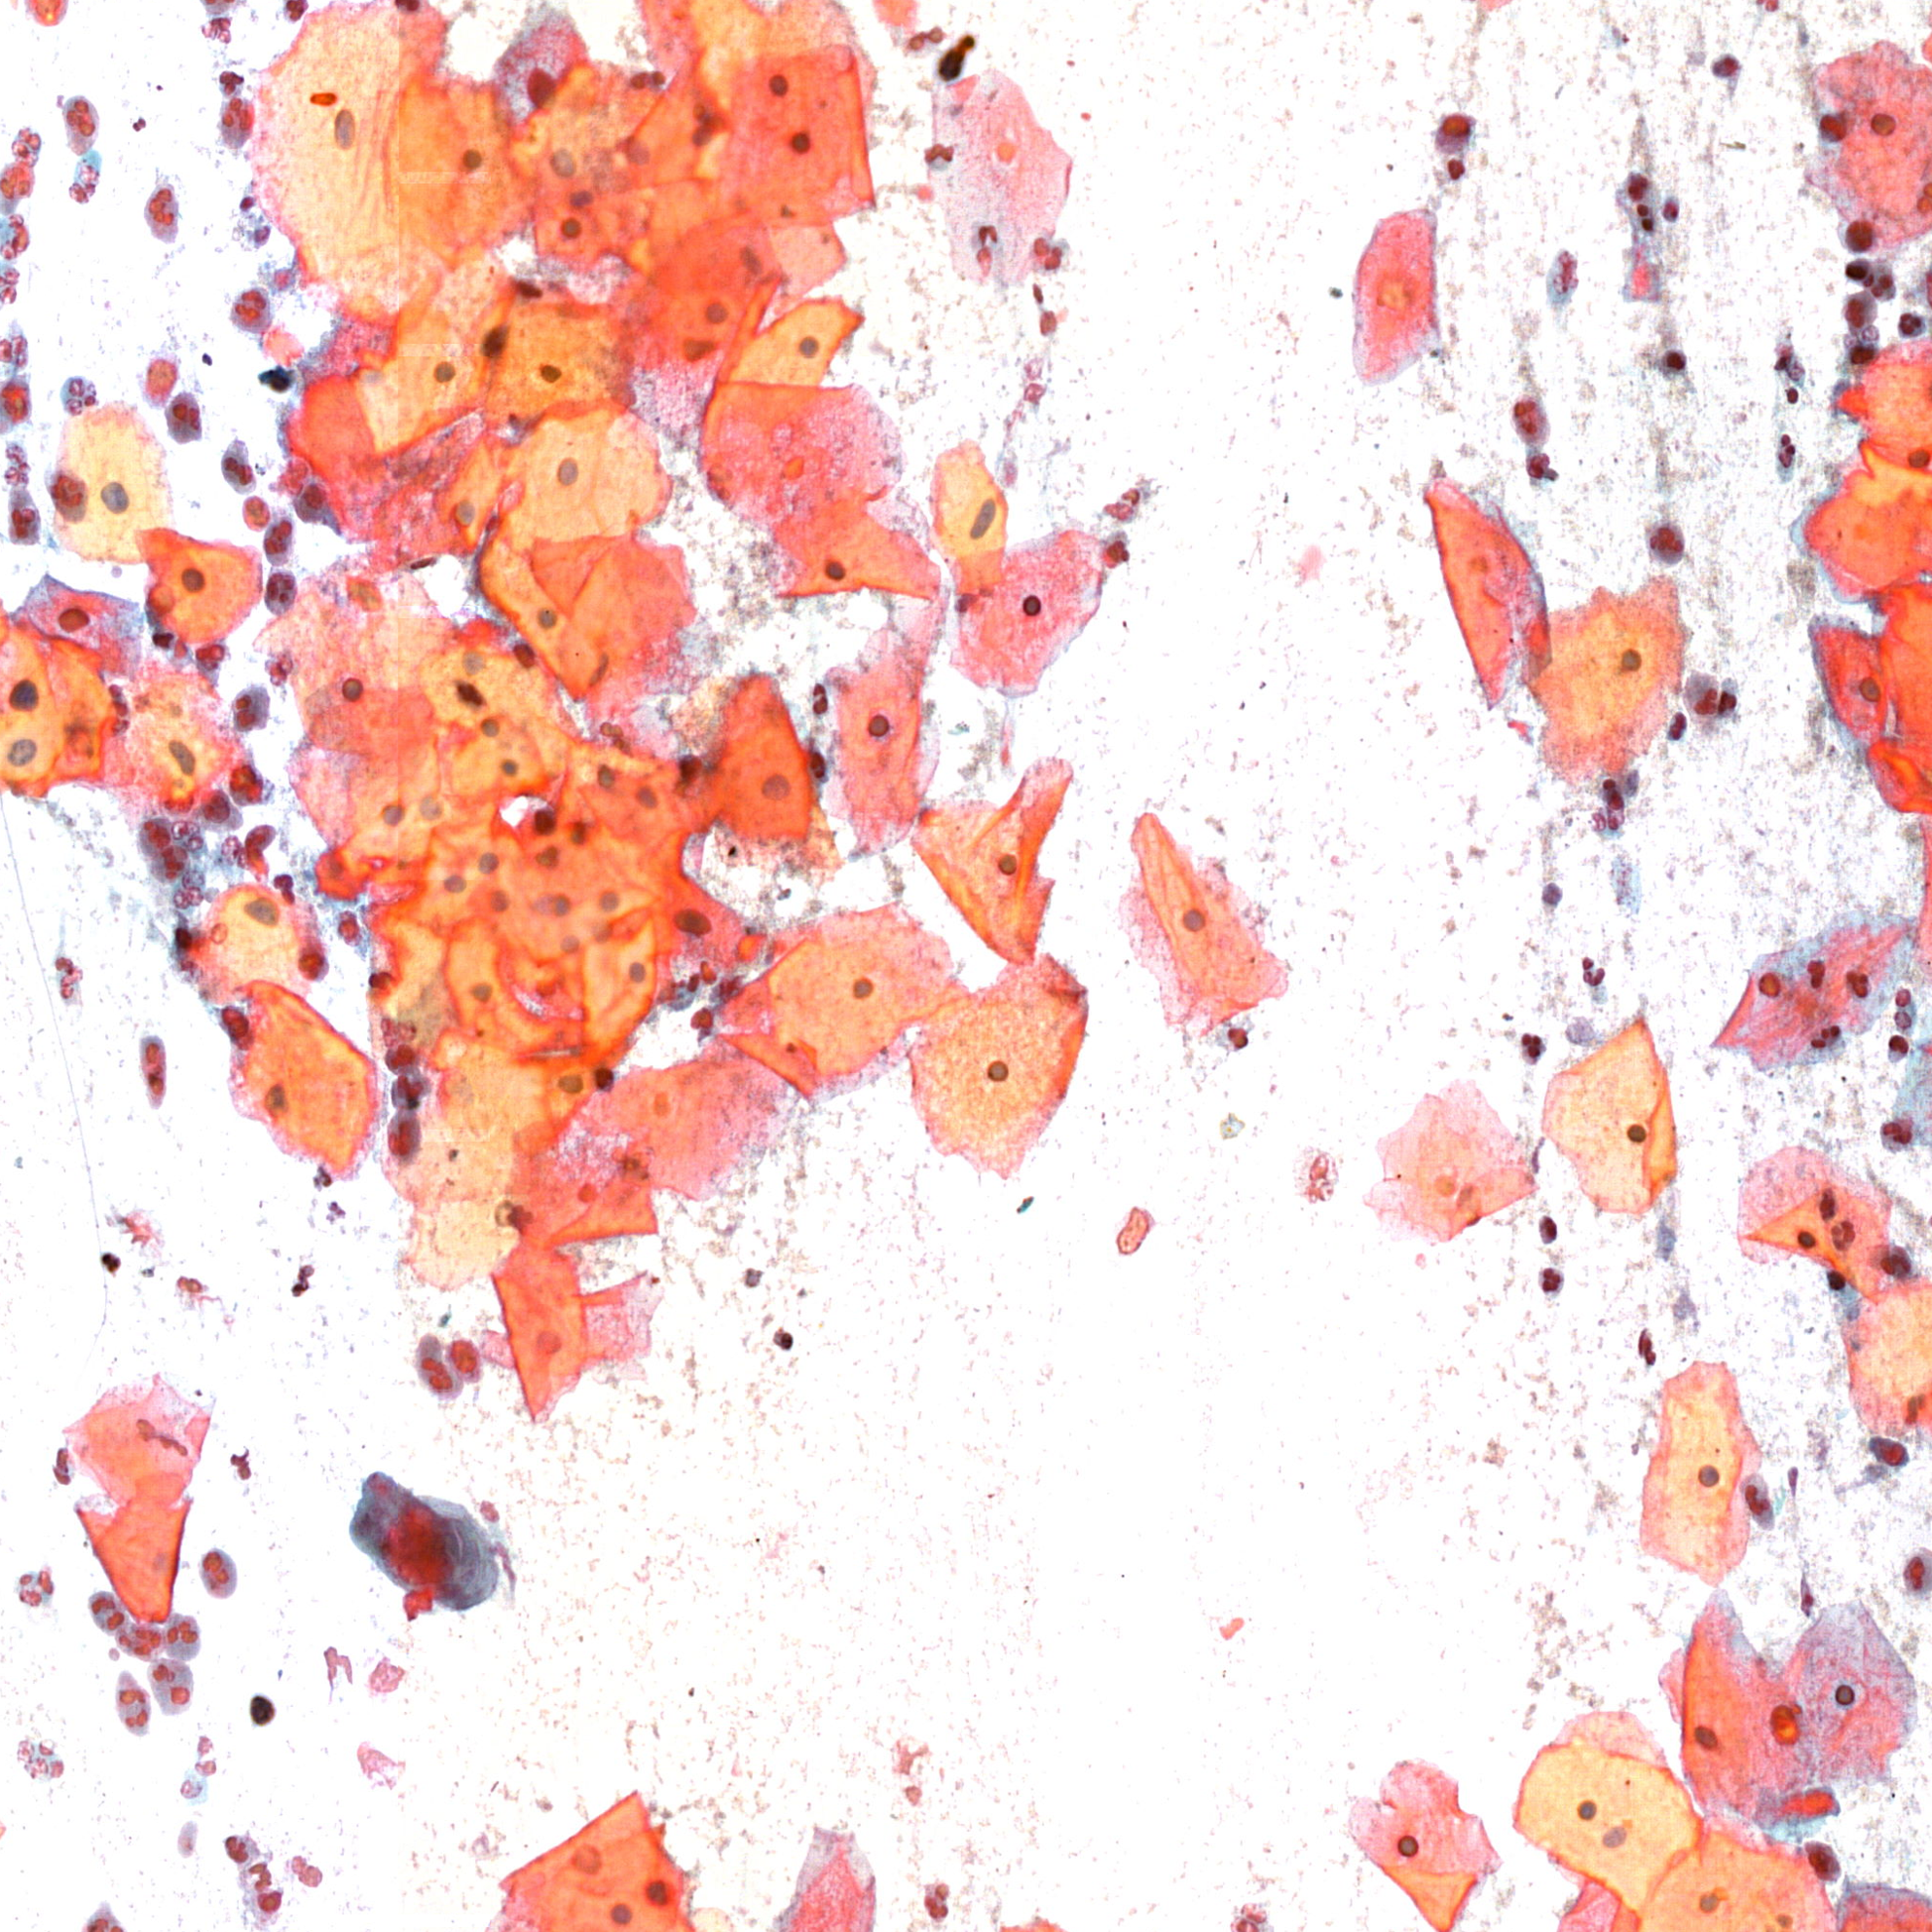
Digitized Pap smear, conventional preparation.
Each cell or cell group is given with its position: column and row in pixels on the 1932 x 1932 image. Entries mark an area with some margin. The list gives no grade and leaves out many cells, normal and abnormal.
Epithelial cell abnormality: column 426, row 1547
Normal, NILM: column 1003, row 183; column 392, row 465; column 614, row 602; column 360, row 712; column 1205, row 945; column 795, row 1019; column 280, row 1022; column 1622, row 1120; column 1451, row 1164; column 1706, row 1464; column 124, row 1502; column 1753, row 1711; column 1590, row 1750; column 1547, row 1760; column 1425, row 1832; column 1597, row 1871; column 593, row 1872